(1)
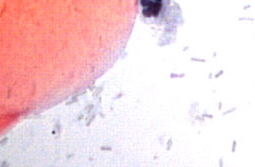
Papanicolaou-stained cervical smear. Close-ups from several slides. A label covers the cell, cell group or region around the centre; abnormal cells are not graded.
Classified as unsuitable for assessment.
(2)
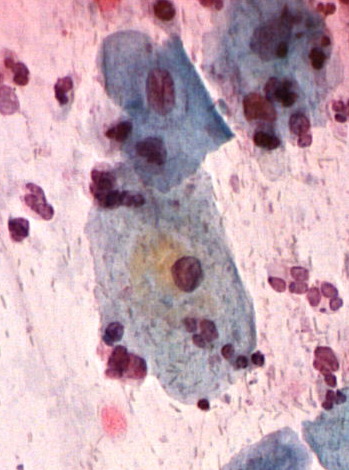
Normal cells (NILM).
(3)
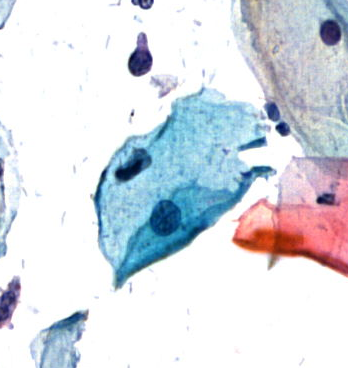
Read as normal cells (NILM).
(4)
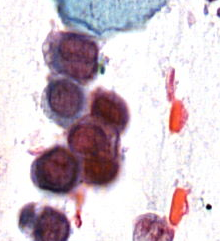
Interpretation: normal cells (NILM).